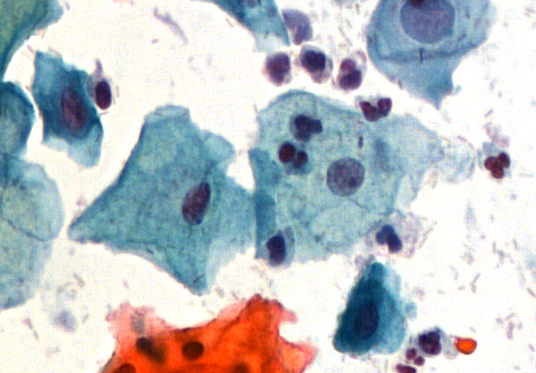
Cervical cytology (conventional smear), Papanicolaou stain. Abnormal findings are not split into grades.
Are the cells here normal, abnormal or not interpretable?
Classified as normal cells (NILM).